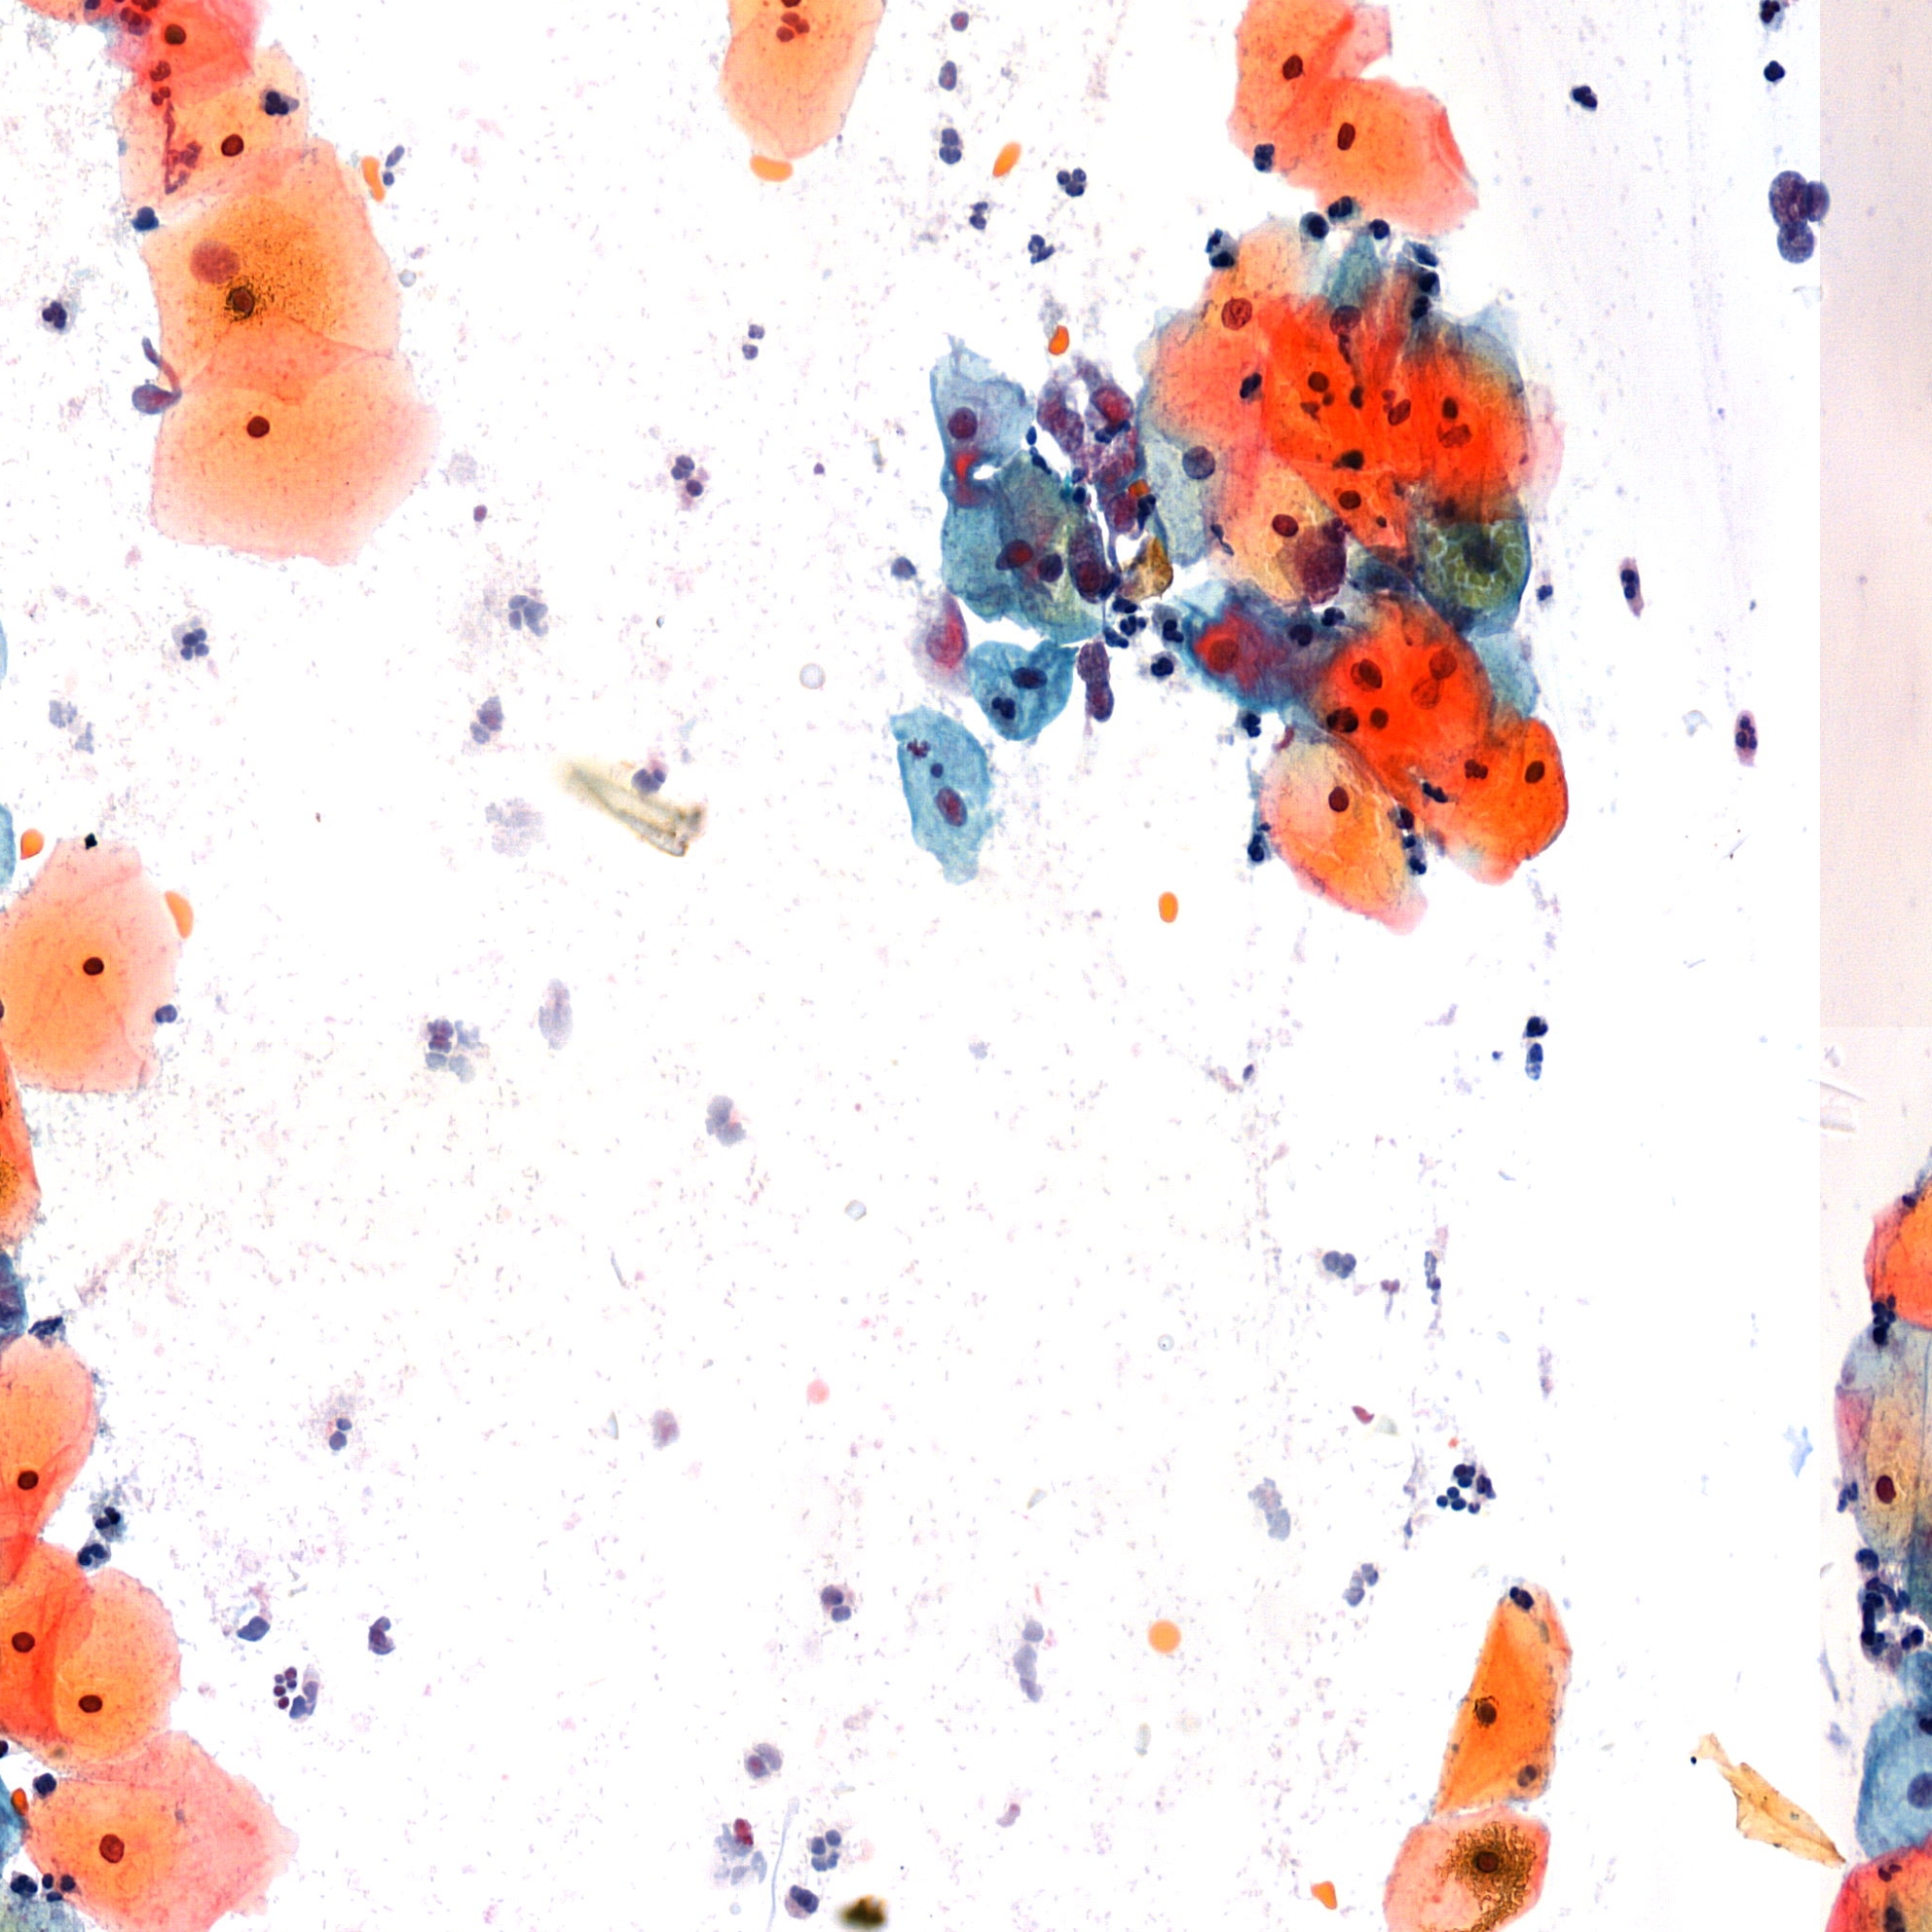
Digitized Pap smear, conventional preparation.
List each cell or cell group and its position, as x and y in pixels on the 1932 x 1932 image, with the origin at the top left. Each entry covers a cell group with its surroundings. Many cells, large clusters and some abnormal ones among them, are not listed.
Abnormal cells (epithelial cell abnormality): x=947, y=794
Negative for intraepithelial lesion or malignancy (NILM): x=1889, y=1458
Not suitable for evaluation: x=1225, y=650